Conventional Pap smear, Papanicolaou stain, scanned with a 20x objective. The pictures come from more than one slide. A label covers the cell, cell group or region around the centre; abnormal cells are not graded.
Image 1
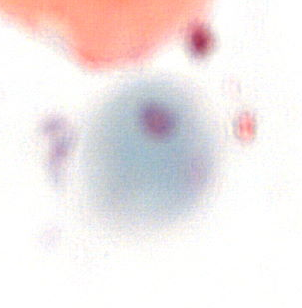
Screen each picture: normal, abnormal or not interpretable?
Classified as not interpretable.
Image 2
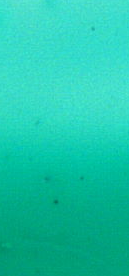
Classified as not interpretable.